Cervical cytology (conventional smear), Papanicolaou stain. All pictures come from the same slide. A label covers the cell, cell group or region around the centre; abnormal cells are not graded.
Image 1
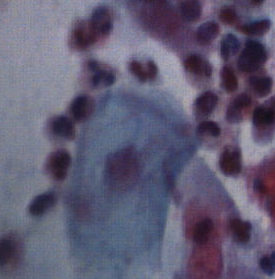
Classified as unsuitable for assessment.
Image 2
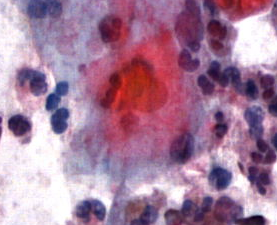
Interpretation: normal, NILM.
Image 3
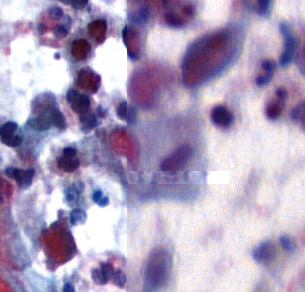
Read as unsuitable for assessment.
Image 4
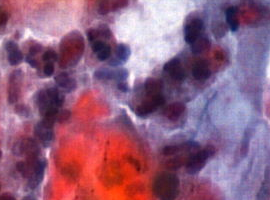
Read as unsuitable for assessment.
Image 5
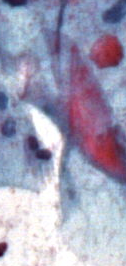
Interpretation: unsuitable for assessment.
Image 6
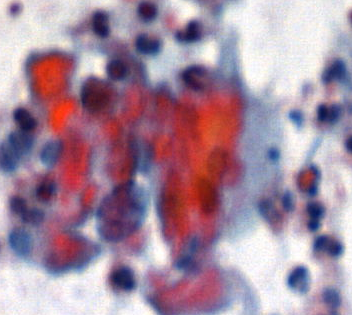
Unsuitable for assessment.
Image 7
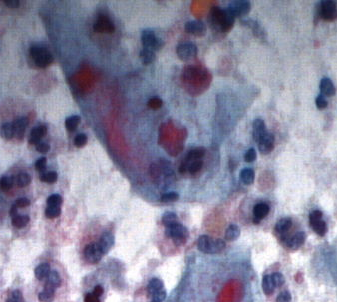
Seen here: unsuitable for assessment.
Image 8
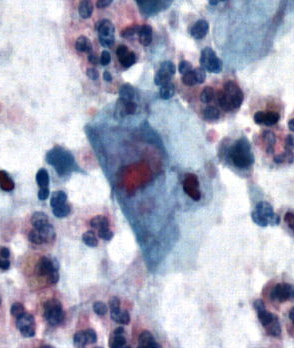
Read as unsuitable for assessment.